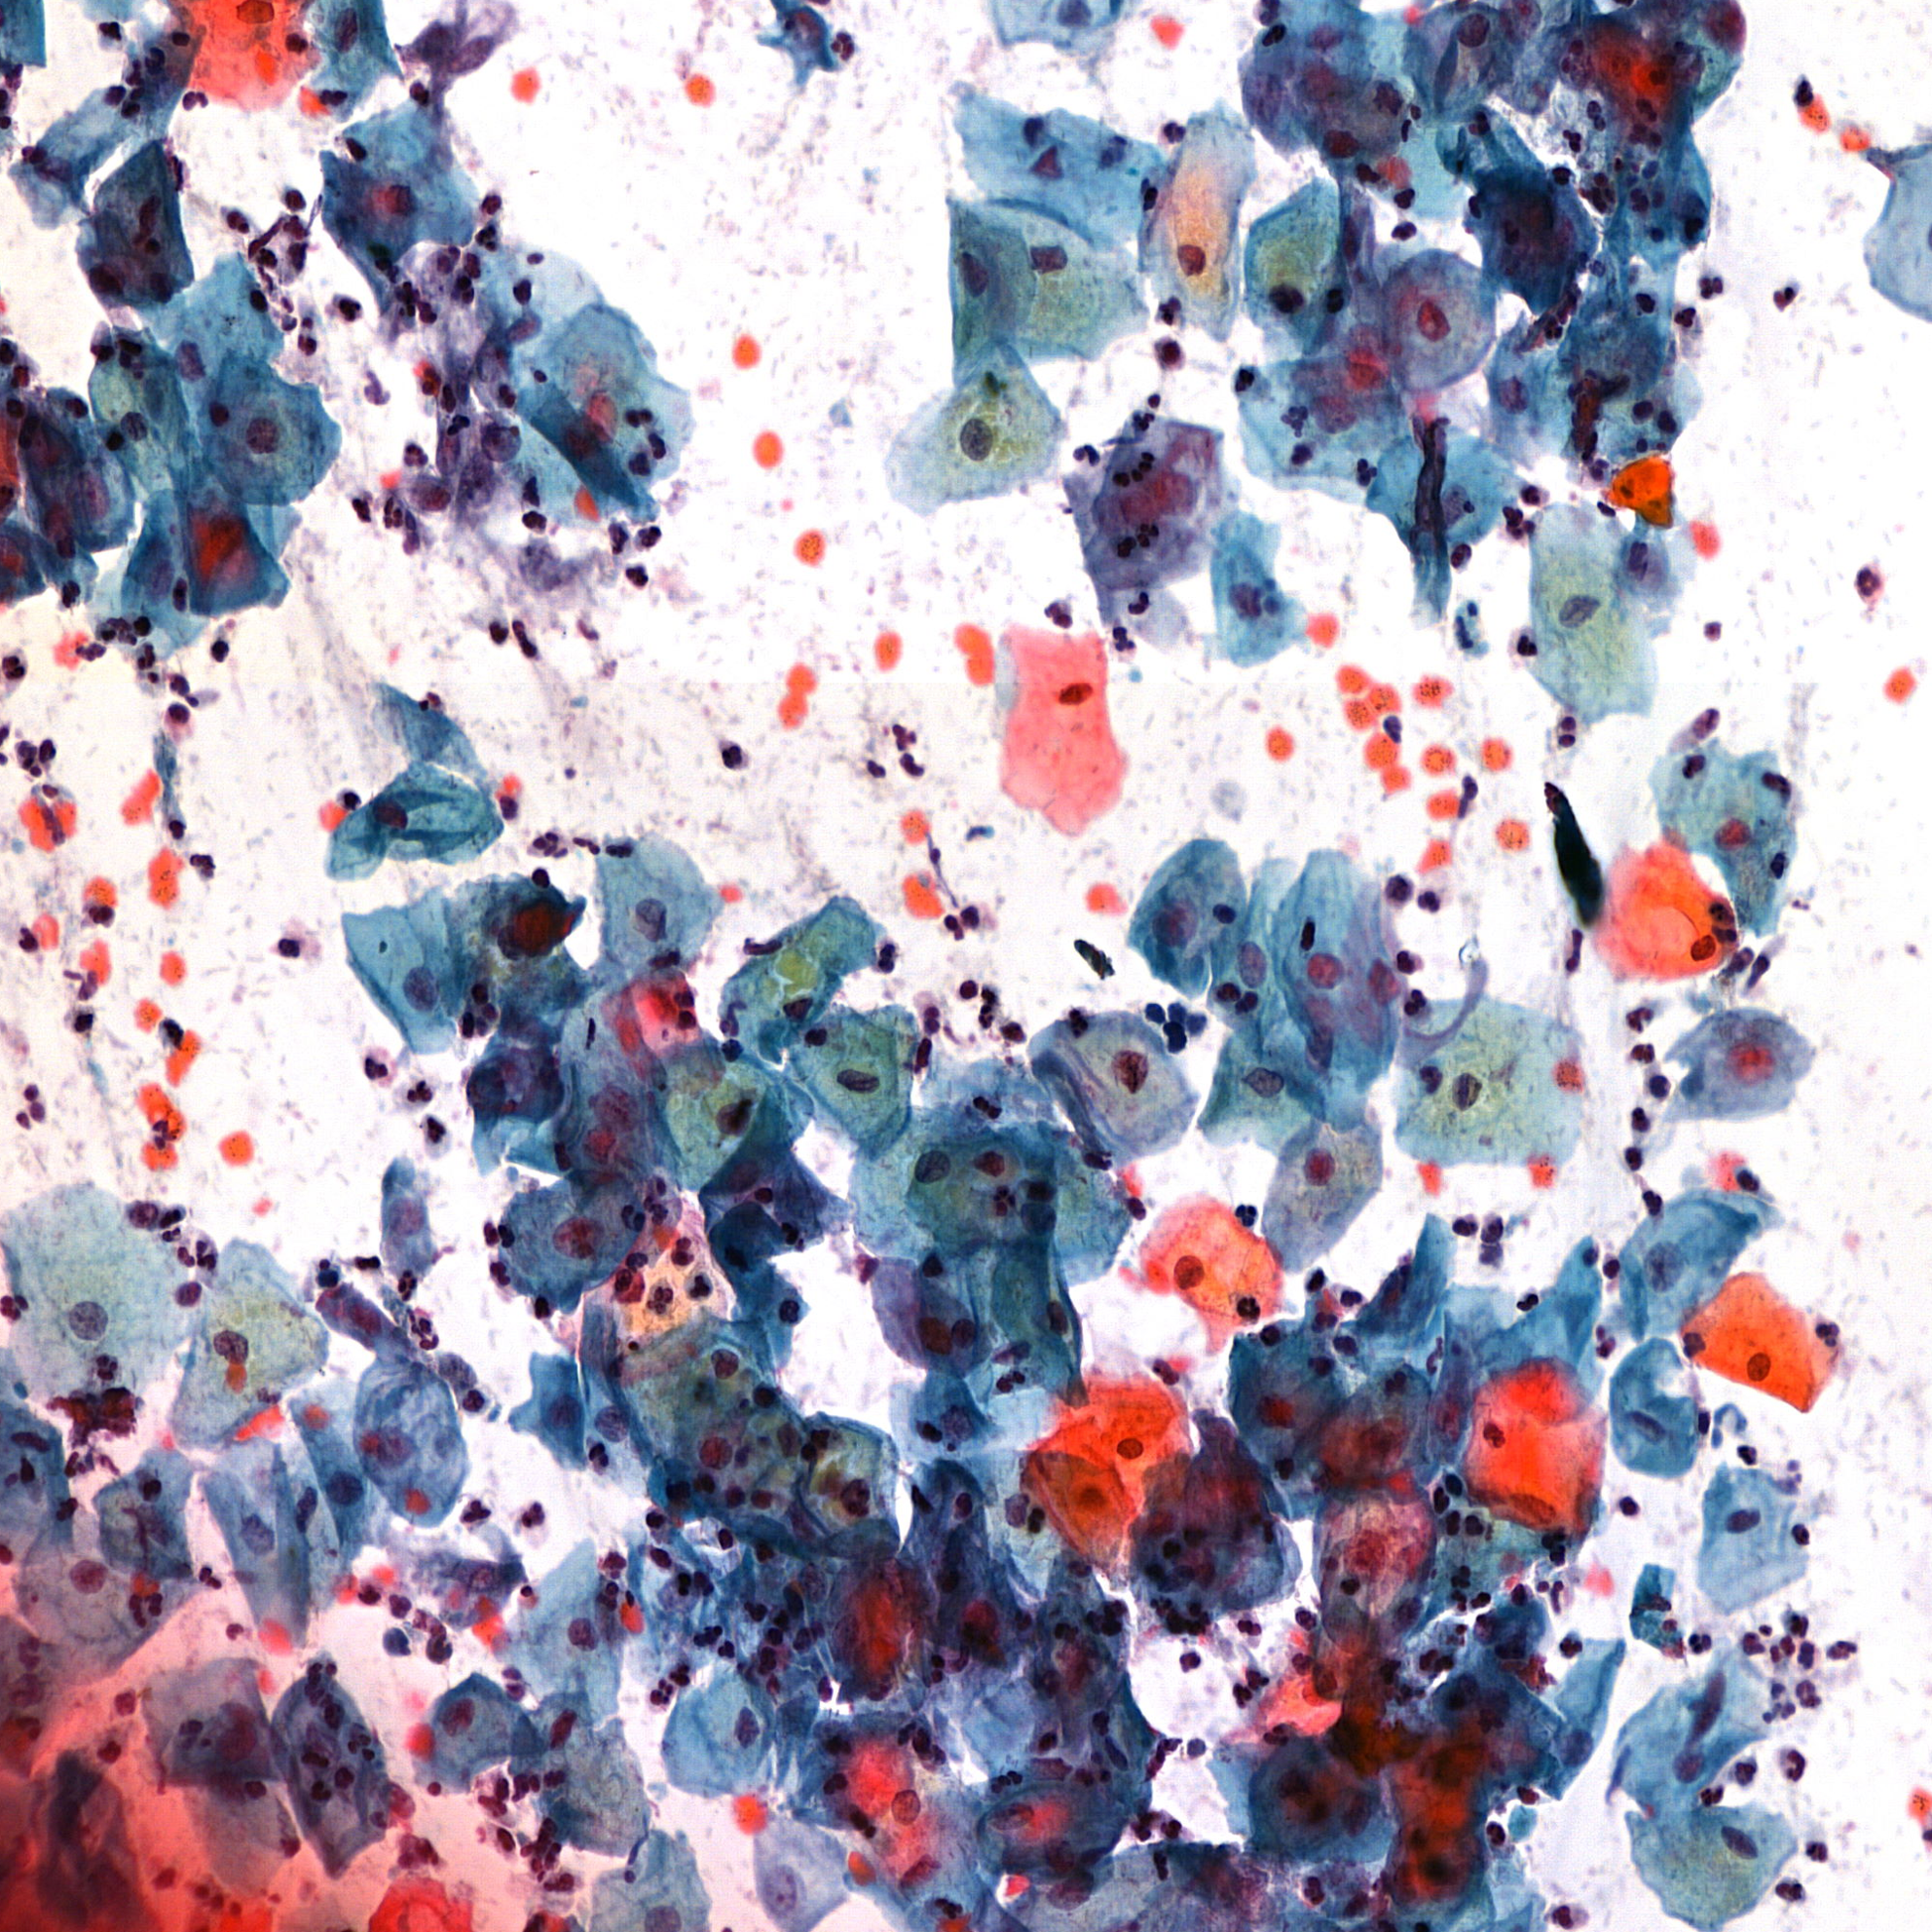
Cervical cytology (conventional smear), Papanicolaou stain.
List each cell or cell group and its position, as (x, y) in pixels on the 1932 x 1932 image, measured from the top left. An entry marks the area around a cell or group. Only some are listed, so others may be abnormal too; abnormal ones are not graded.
Abnormal epithelial cells: (560, 1252)
Negative for intraepithelial lesion or malignancy (NILM): (353, 39); (1362, 89); (402, 189); (579, 384); (1172, 524); (1606, 614); (1726, 836); (1743, 1063); (1694, 1258); (204, 1306); (1657, 1419); (831, 1440); (1753, 1539); (738, 1731)